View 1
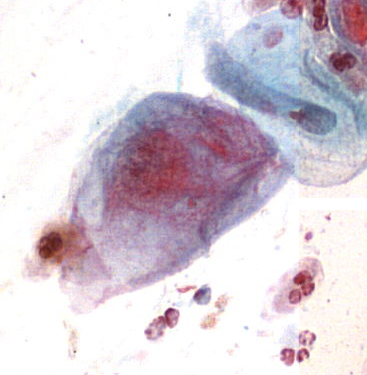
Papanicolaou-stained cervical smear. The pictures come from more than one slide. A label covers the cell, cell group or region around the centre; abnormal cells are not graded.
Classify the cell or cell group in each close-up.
Read as abnormal epithelial cells.
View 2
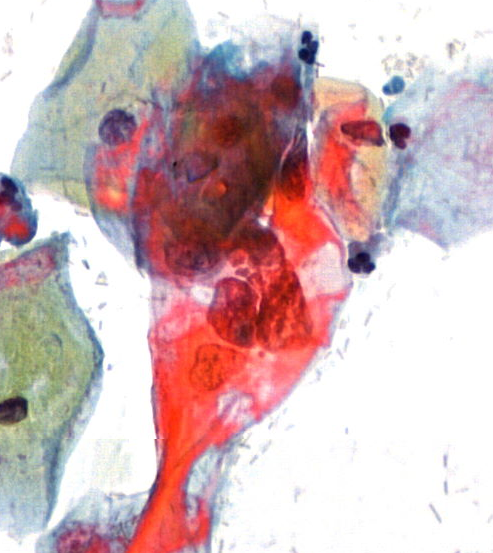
Classified as abnormal epithelial cells.
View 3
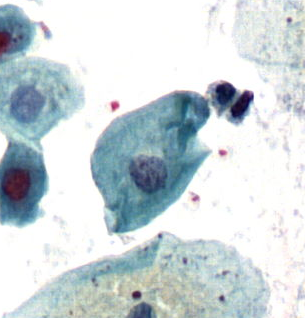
Seen here: abnormal epithelial cells.
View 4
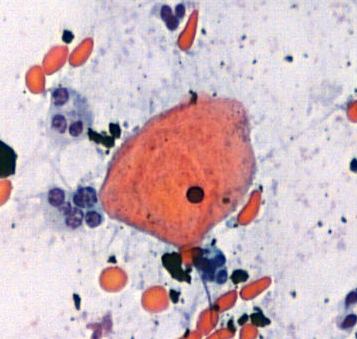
Interpretation: negative for intraepithelial lesion or malignancy (NILM).
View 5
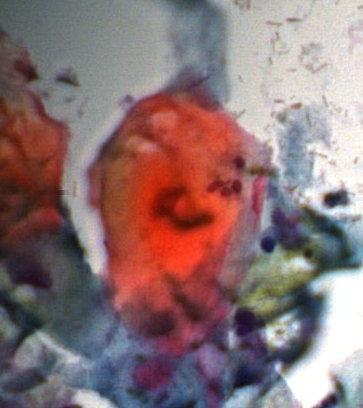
Read as unsuitable for assessment.
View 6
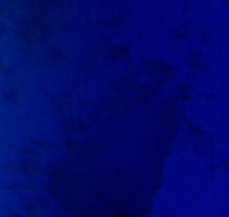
Seen here: unsuitable for assessment.
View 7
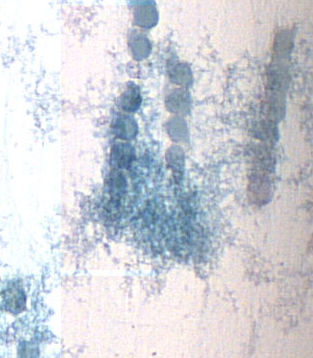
Interpretation: unsuitable for assessment.
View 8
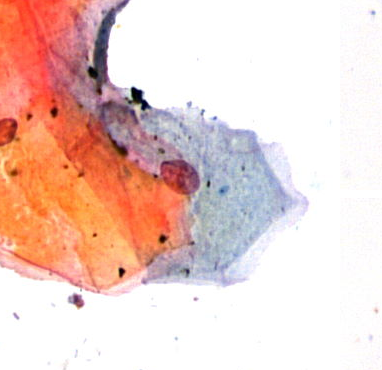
Negative for intraepithelial lesion or malignancy (NILM).